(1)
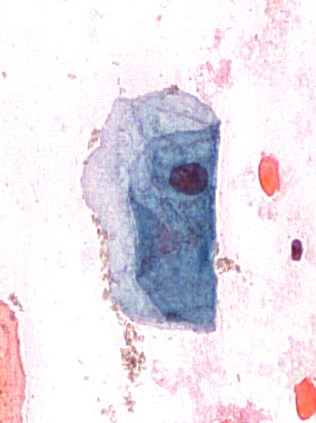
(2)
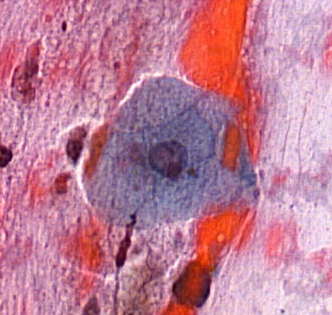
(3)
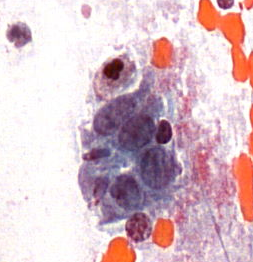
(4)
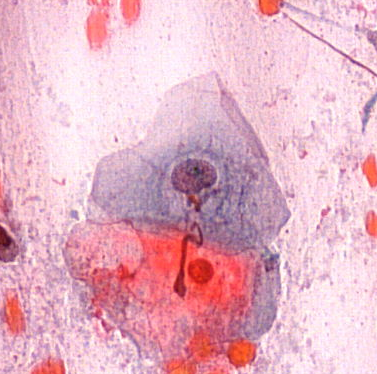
Cervical cytology (conventional smear), Papanicolaou stain.
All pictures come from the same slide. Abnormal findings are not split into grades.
Image 1: normal, NILM
Image 2: normal, NILM
Image 3: normal, NILM
Image 4: normal, NILM